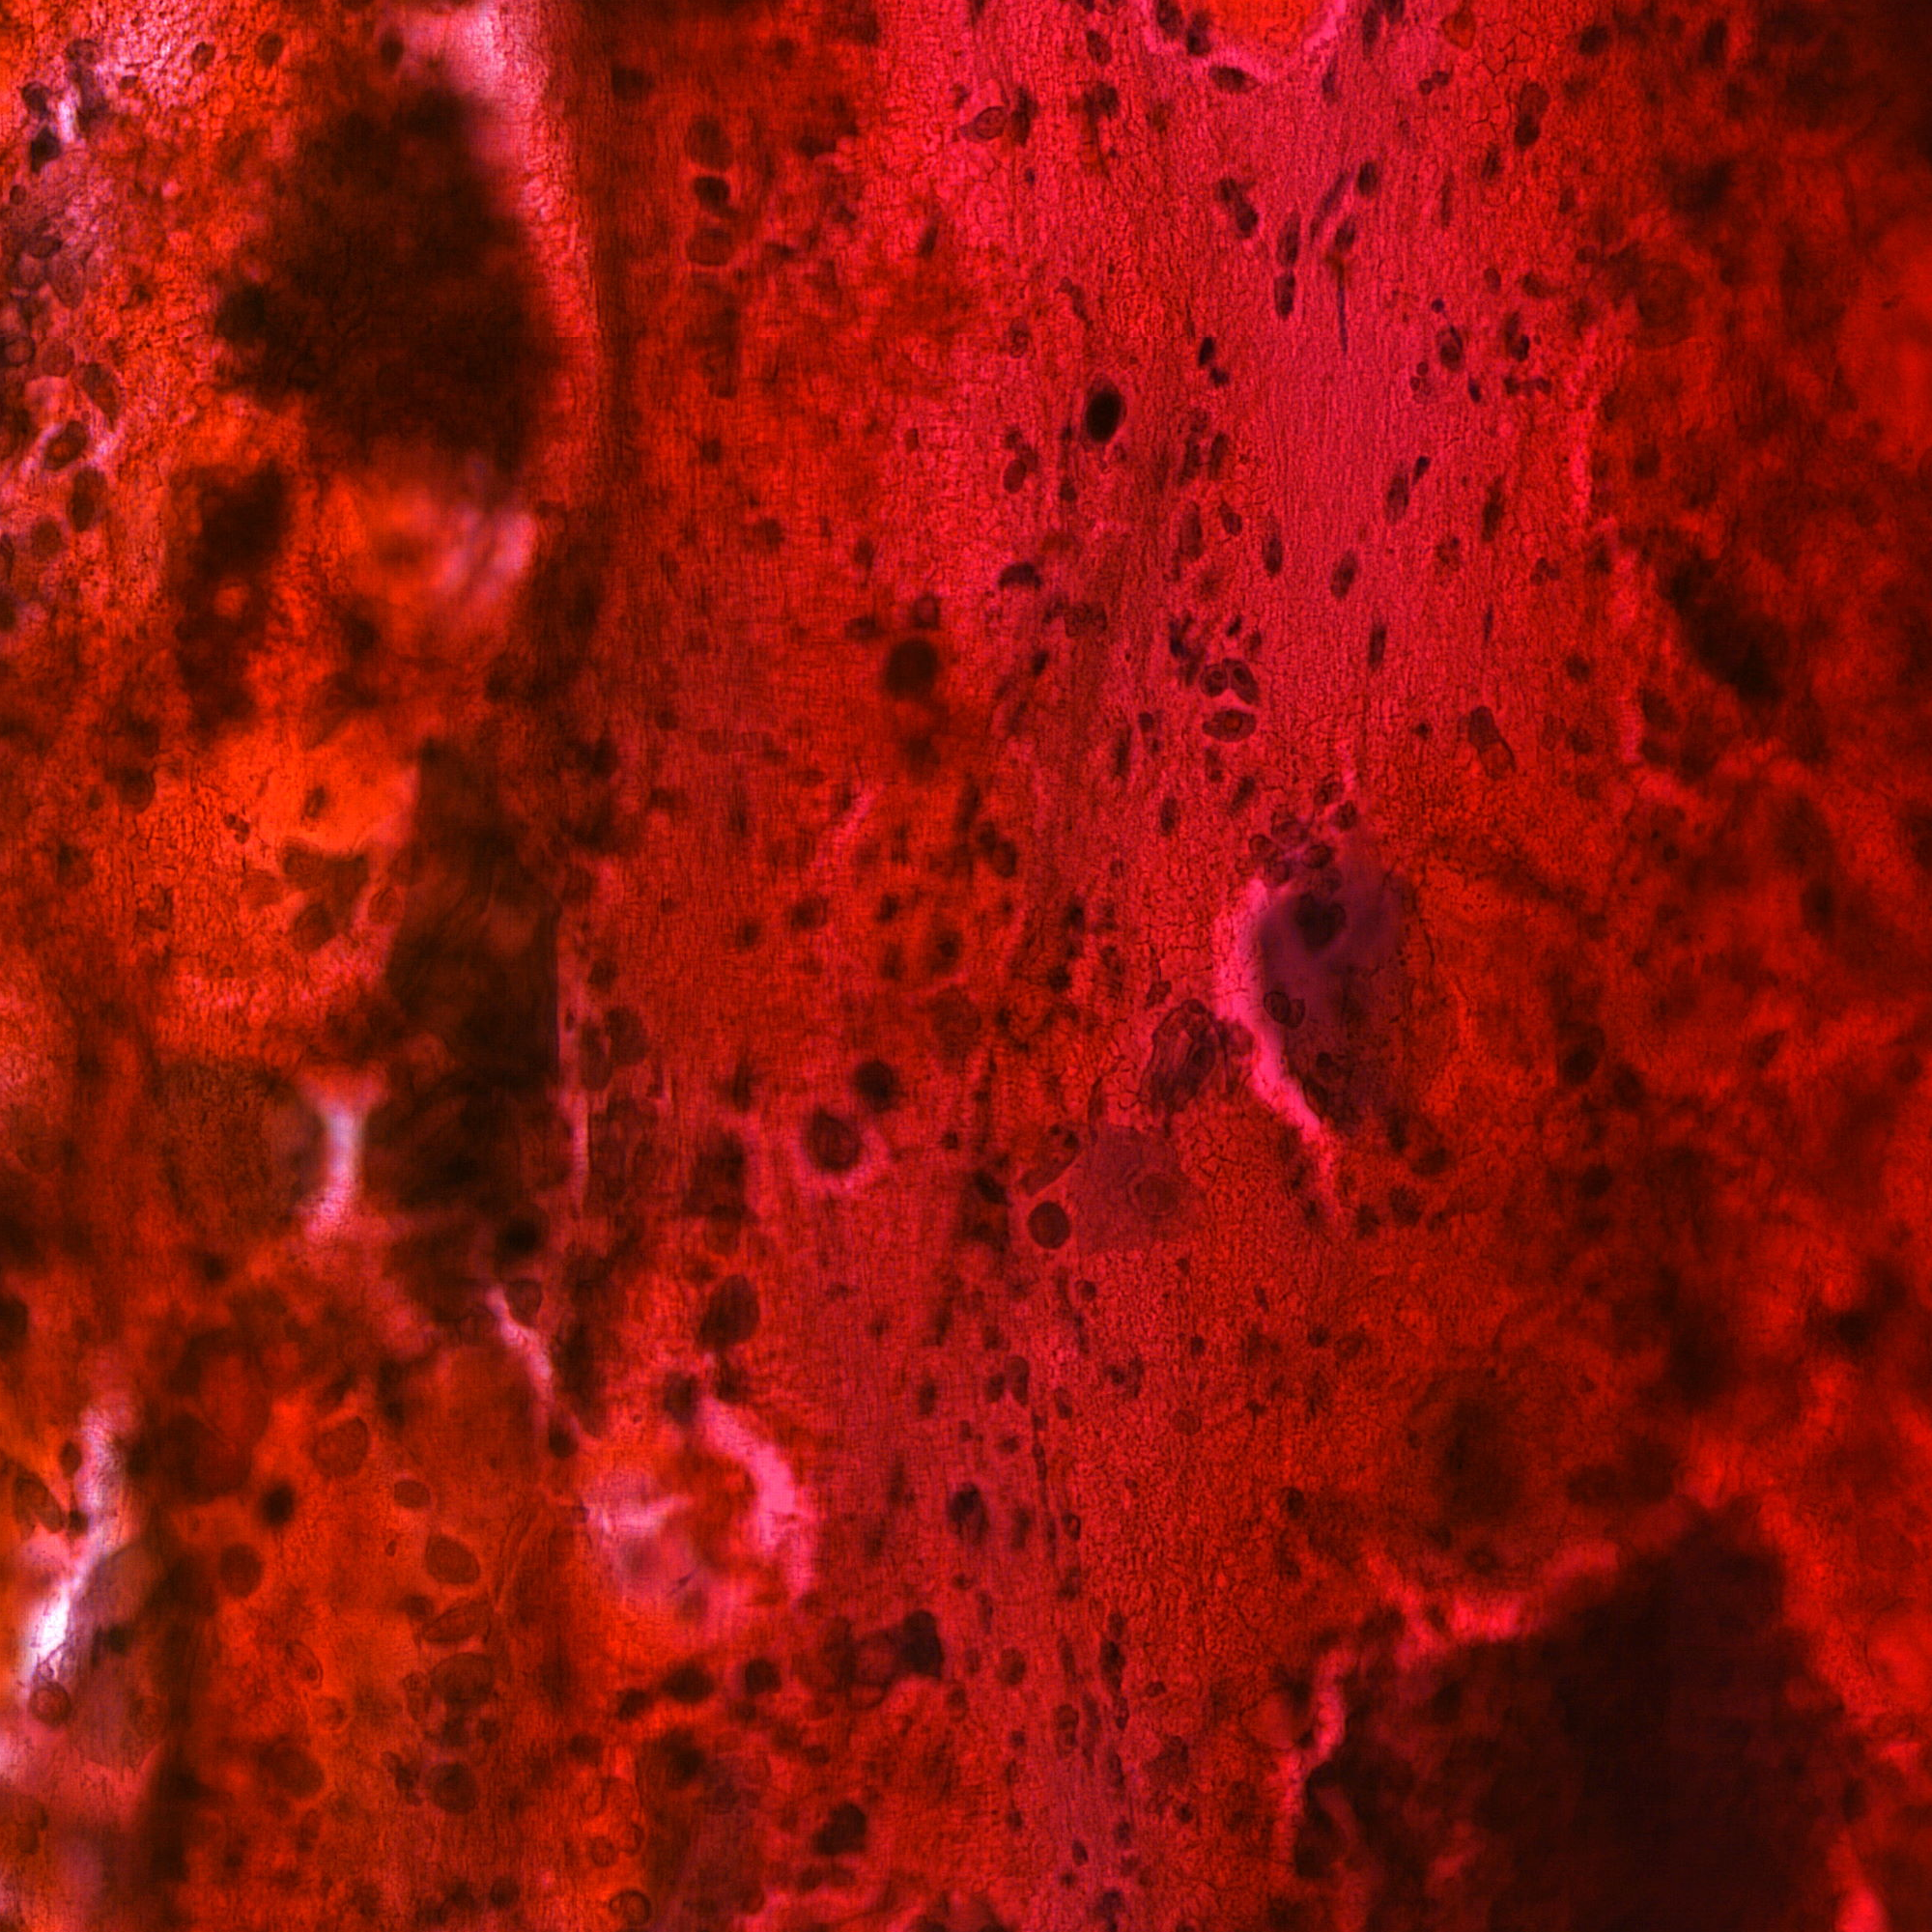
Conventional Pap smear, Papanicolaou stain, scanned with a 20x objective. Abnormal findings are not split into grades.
Screening result: not suitable for evaluation